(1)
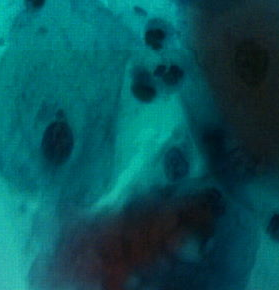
Conventional Pap smear, Papanicolaou stain, scanned with a 20x objective.
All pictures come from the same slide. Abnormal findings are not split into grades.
Classified as not interpretable.
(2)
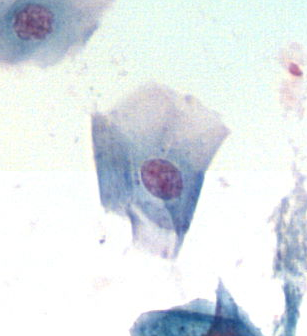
Negative for intraepithelial lesion or malignancy (NILM).
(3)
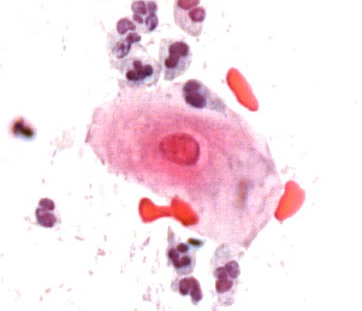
Interpretation: negative for intraepithelial lesion or malignancy (NILM).
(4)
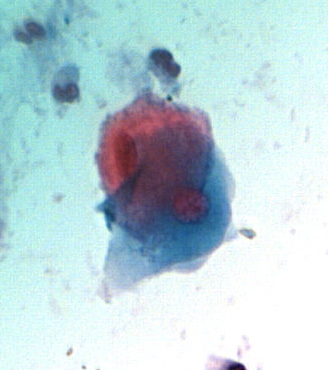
Interpretation: negative for intraepithelial lesion or malignancy (NILM).
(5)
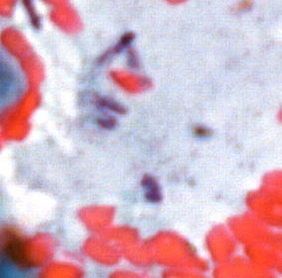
Seen here: not interpretable.
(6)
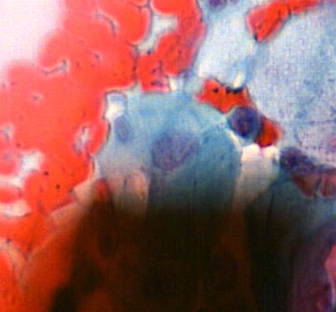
Interpretation: not interpretable.